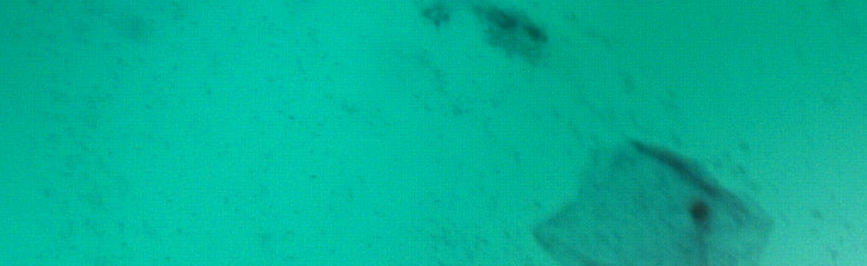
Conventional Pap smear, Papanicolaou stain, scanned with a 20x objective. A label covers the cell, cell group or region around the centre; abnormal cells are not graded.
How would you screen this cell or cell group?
Unsuitable for assessment.